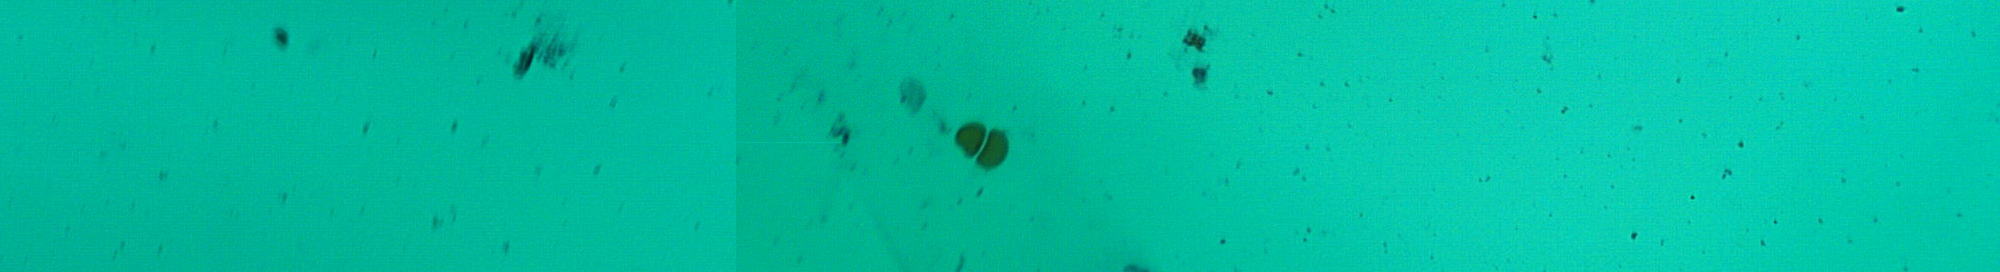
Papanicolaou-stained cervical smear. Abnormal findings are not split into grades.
{"screening_result": "not interpretable"}